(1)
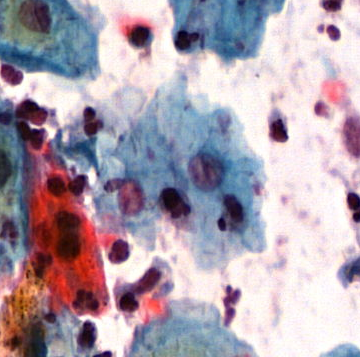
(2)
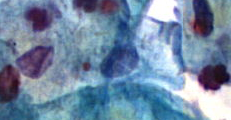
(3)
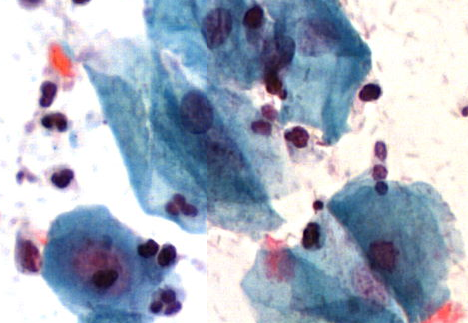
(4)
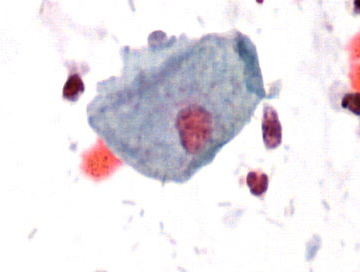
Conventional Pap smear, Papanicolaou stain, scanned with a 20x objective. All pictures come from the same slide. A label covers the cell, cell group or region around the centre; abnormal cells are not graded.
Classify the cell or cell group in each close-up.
Image 1: no epithelial abnormality (NILM)
Image 2: epithelial cell abnormality
Image 3: epithelial cell abnormality
Image 4: no epithelial abnormality (NILM)